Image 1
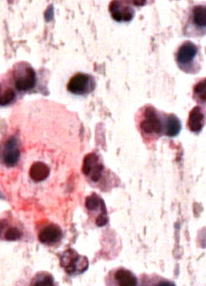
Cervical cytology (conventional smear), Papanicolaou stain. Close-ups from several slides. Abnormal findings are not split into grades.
Read as negative for intraepithelial lesion or malignancy (NILM).
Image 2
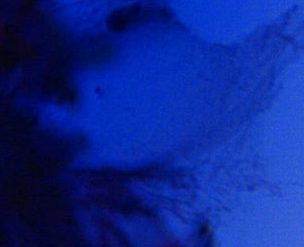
Not suitable for evaluation.
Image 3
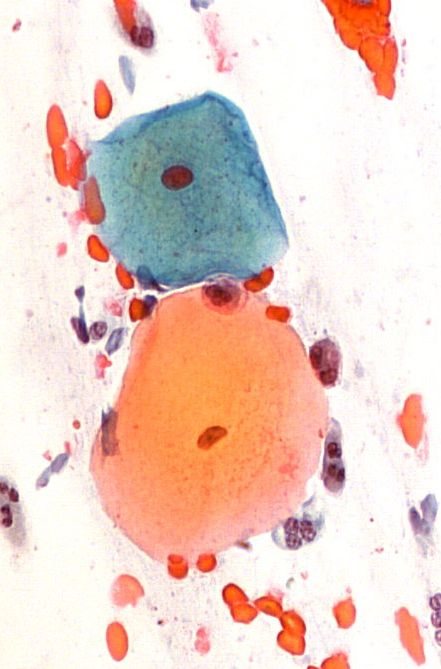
Interpretation: negative for intraepithelial lesion or malignancy (NILM).
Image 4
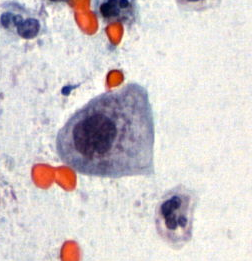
Interpretation: epithelial cell abnormality.